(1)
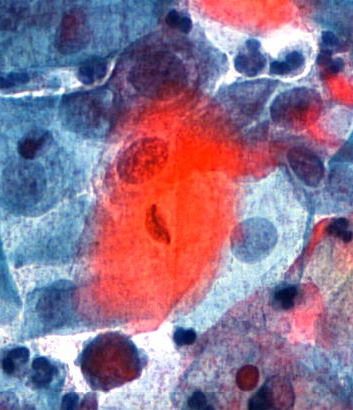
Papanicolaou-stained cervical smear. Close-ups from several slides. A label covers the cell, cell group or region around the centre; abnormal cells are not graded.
Epithelial cell abnormality.
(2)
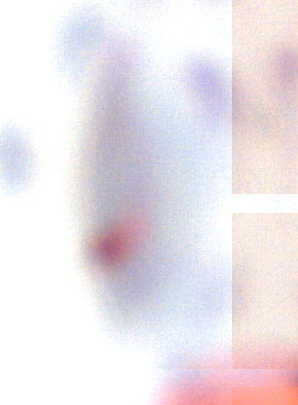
Interpretation: not suitable for evaluation.
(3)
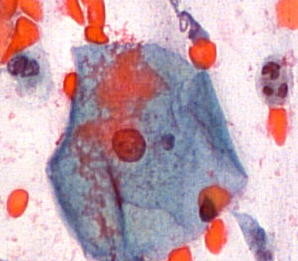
Negative for intraepithelial lesion or malignancy (NILM).
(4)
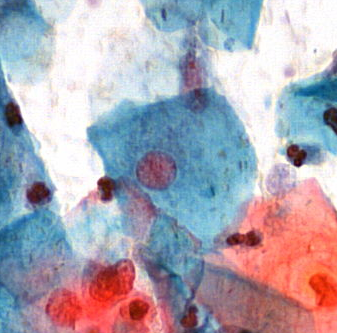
Interpretation: negative for intraepithelial lesion or malignancy (NILM).
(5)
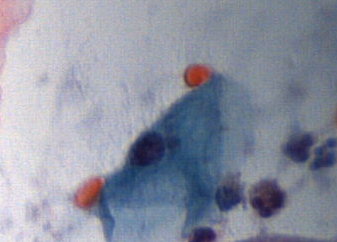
Classified as negative for intraepithelial lesion or malignancy (NILM).